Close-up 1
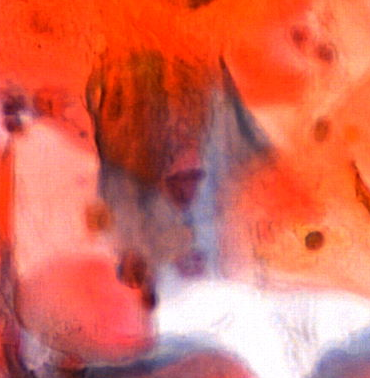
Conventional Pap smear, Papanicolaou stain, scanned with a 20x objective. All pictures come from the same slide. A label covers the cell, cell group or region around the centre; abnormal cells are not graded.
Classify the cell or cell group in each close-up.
Read as not suitable for evaluation.
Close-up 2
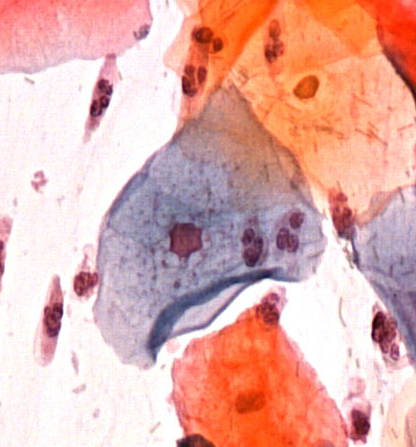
Read as no epithelial abnormality (NILM).
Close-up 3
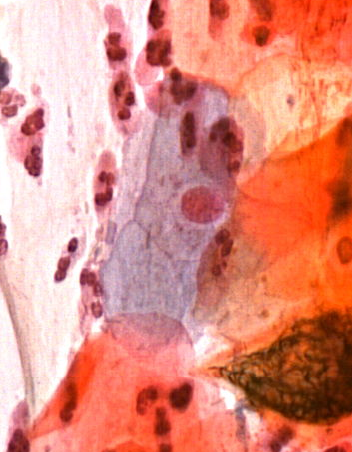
Interpretation: no epithelial abnormality (NILM).
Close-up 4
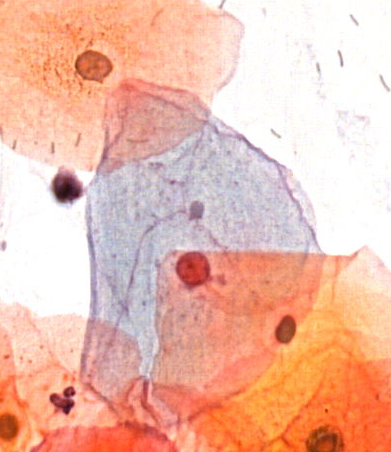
Interpretation: no epithelial abnormality (NILM).